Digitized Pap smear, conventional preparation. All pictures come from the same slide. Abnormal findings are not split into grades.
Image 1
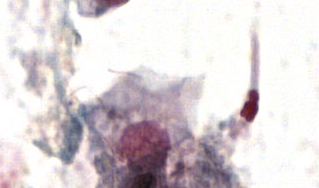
Read as epithelial cell abnormality.
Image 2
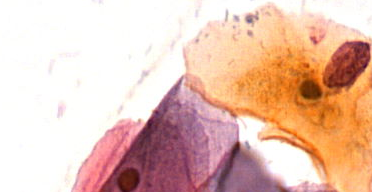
Classified as normal cells (NILM).
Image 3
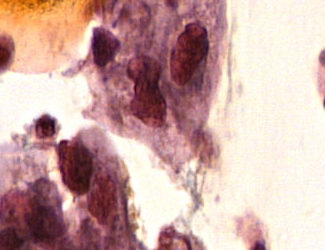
Epithelial cell abnormality.
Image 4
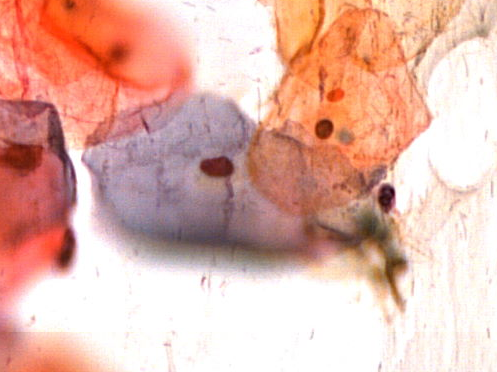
Read as normal cells (NILM).